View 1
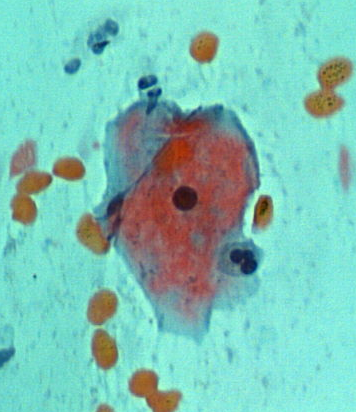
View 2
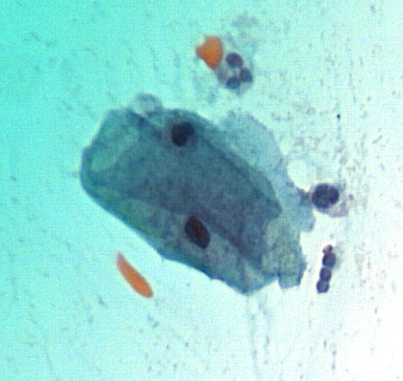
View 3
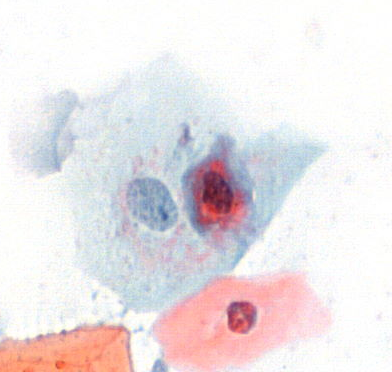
Digitized Pap smear, conventional preparation.
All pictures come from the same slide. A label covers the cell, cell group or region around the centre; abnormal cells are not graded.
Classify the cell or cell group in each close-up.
View 1: normal, NILM
View 2: normal, NILM
View 3: abnormal epithelial cells